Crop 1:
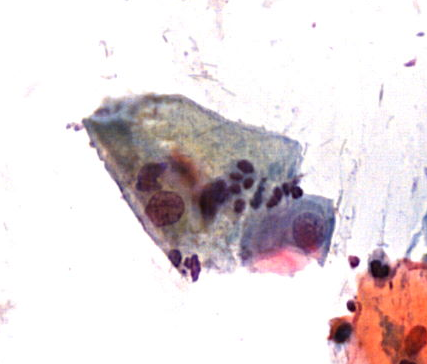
Papanicolaou-stained cervical smear.
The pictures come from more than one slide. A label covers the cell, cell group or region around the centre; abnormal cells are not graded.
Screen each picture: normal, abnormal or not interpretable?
Classified as normal, NILM.
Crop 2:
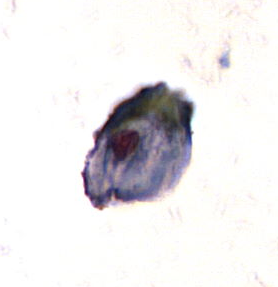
Classified as abnormal epithelial cells.
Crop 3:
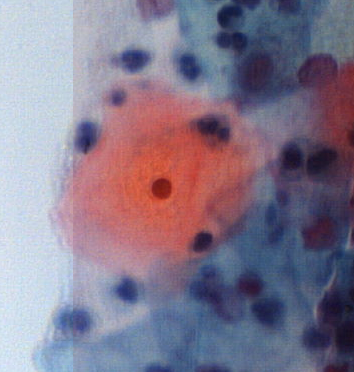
Interpretation: normal, NILM.